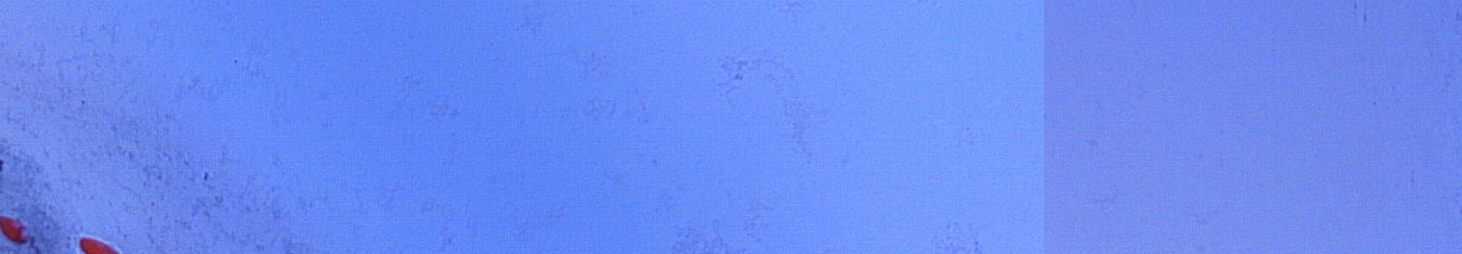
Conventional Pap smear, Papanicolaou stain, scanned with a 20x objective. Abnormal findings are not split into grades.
Screening result: not suitable for evaluation